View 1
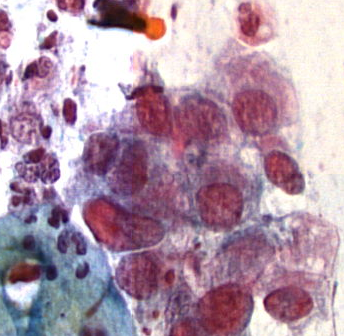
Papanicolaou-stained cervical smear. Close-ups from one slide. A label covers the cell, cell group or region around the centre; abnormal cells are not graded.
Screening result: epithelial cell abnormality
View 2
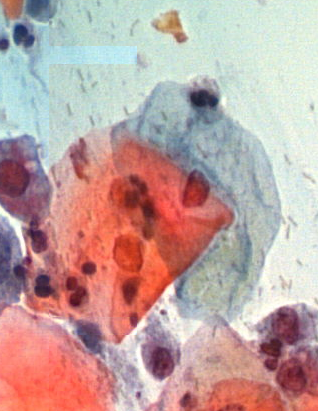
Screening result: normal cells (NILM)
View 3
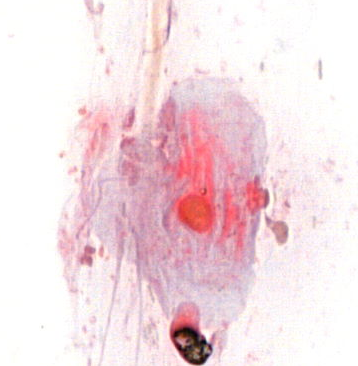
Screening result: normal cells (NILM)
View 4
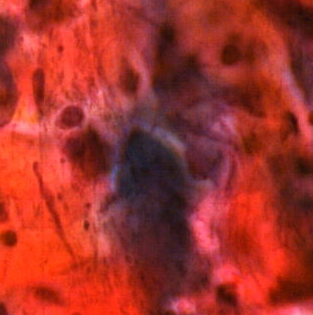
Screening result: not interpretable
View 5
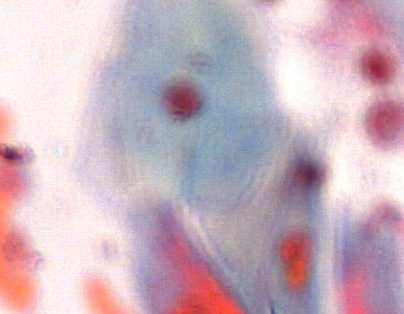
Screening result: not interpretable
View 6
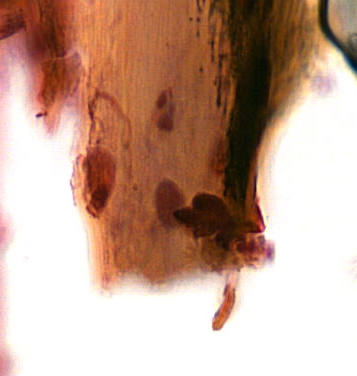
Screening result: not interpretable